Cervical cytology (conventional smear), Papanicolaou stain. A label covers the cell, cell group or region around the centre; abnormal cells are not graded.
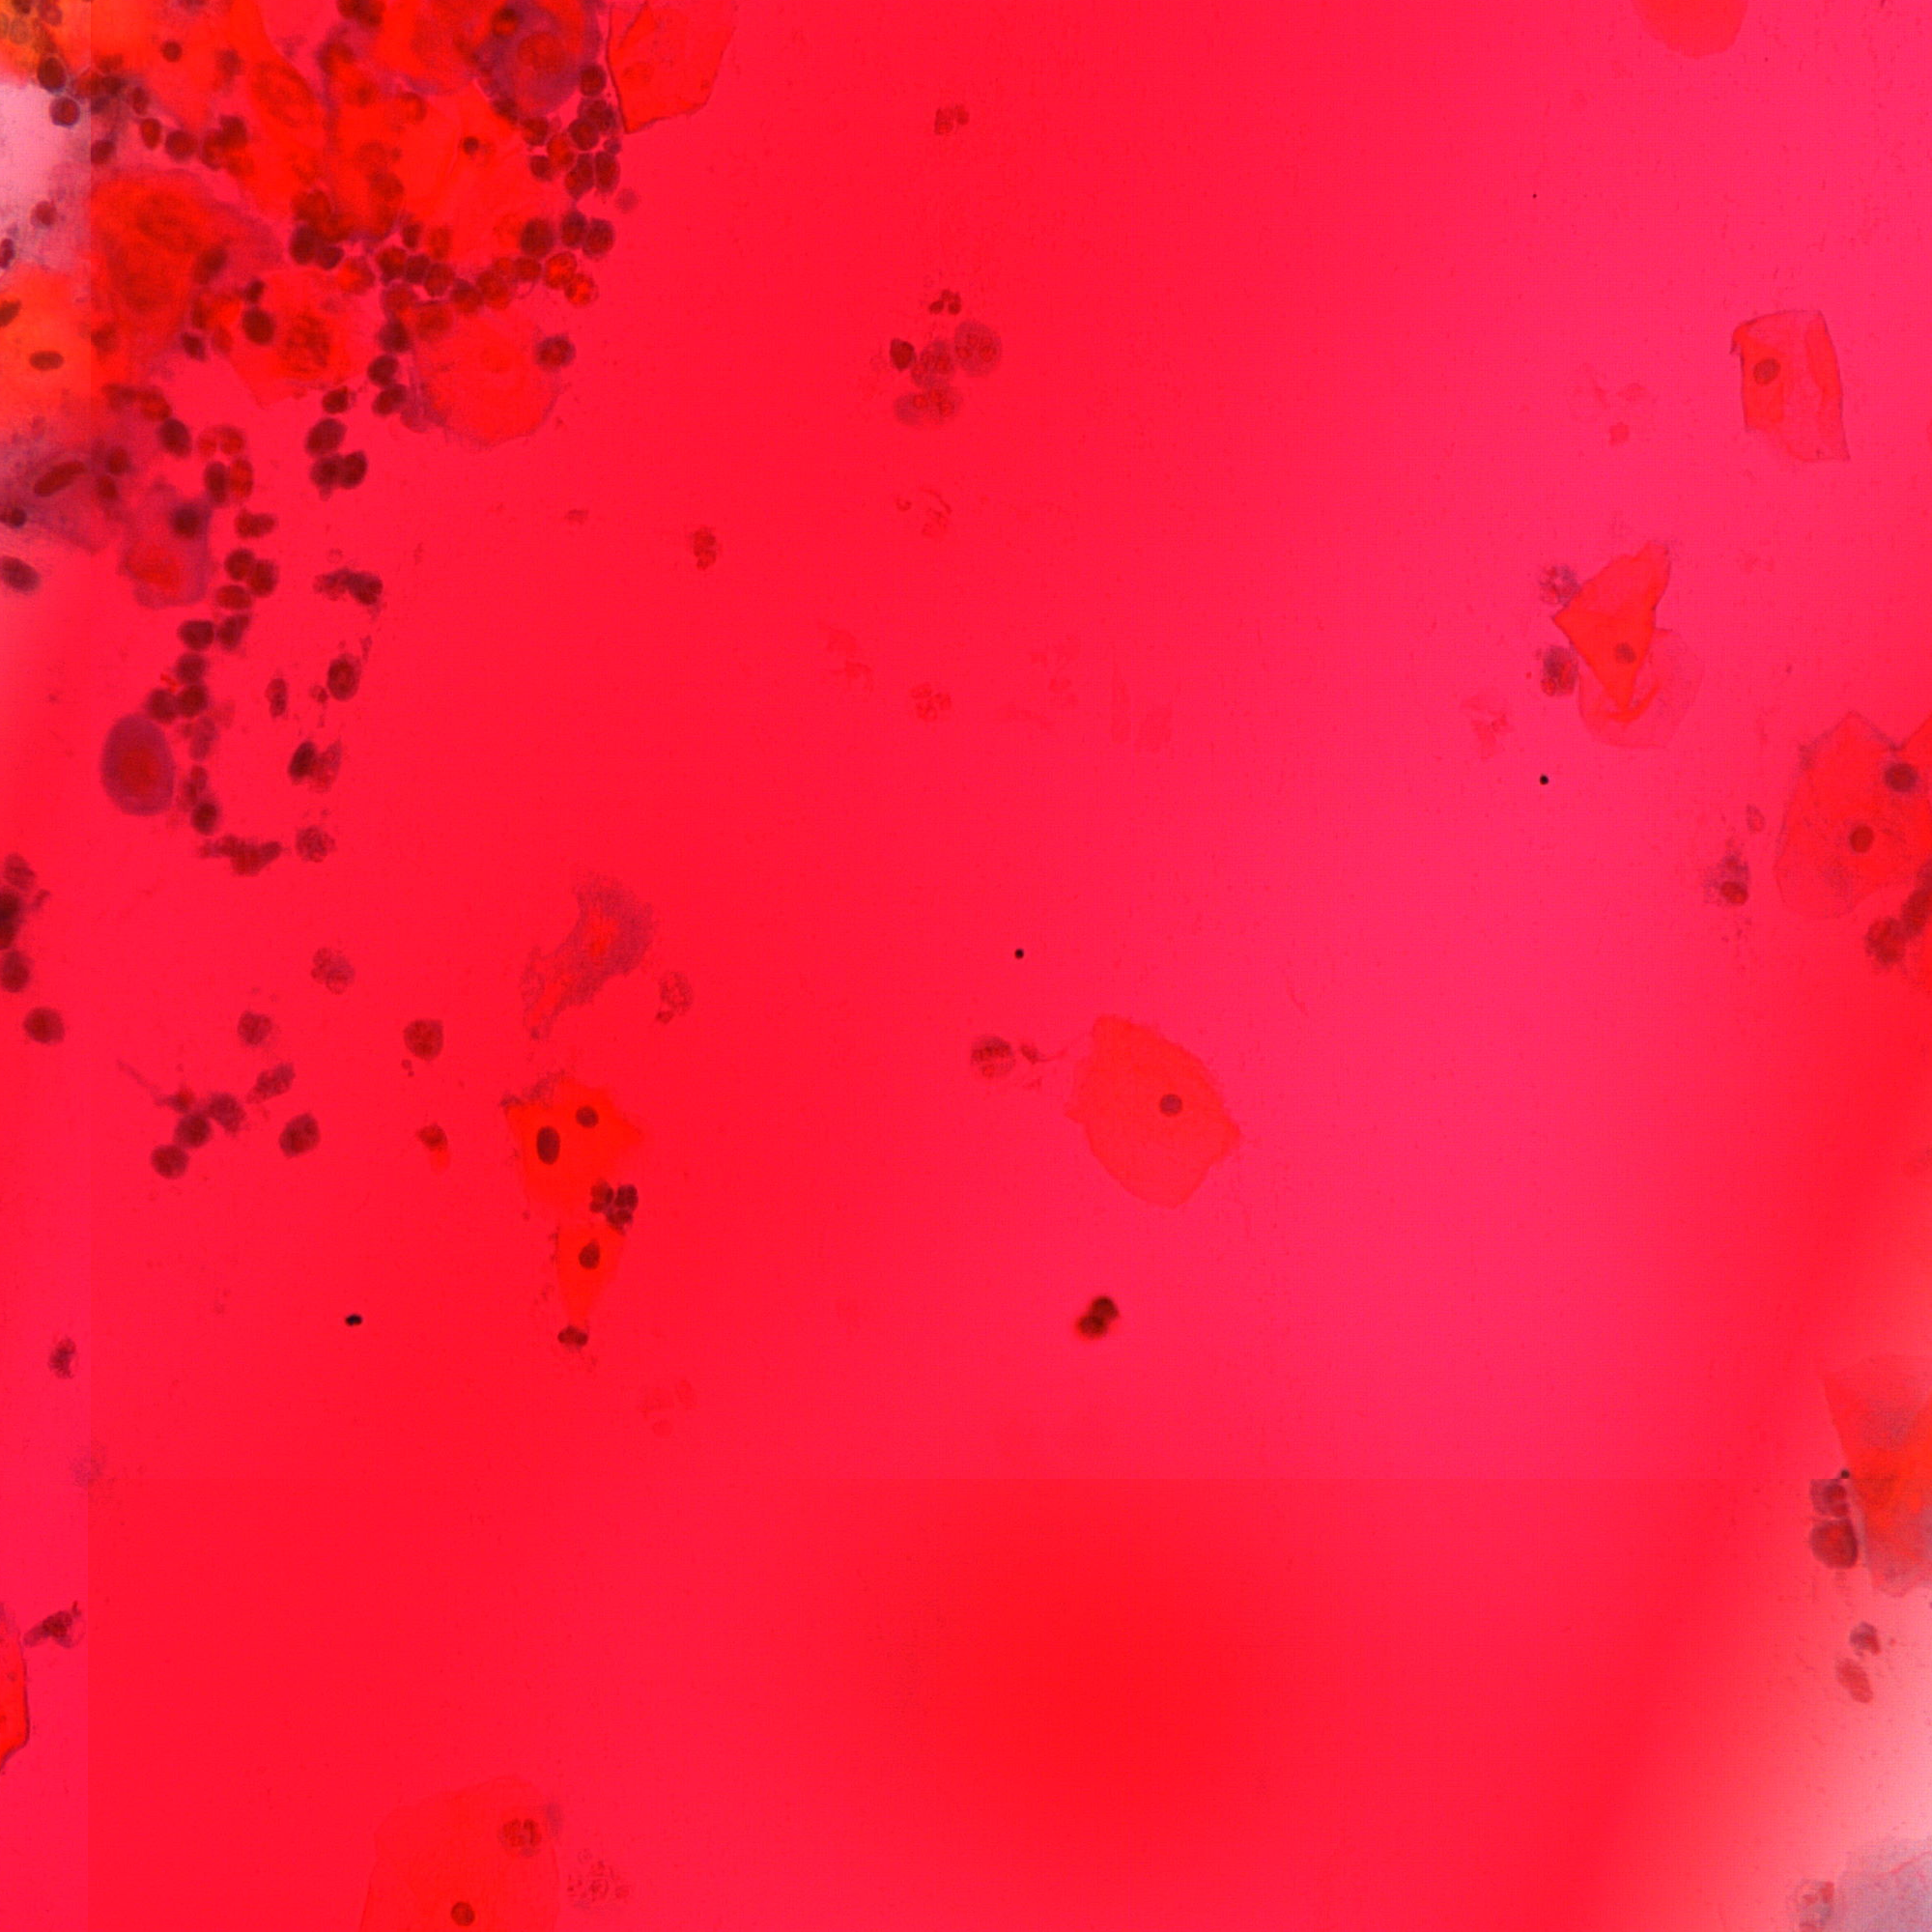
{"screening_result": "not interpretable"}